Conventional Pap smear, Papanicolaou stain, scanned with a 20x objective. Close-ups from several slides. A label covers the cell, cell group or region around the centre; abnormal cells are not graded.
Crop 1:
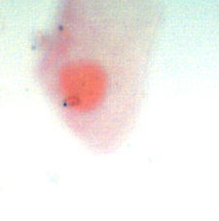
Interpretation: unsuitable for assessment.
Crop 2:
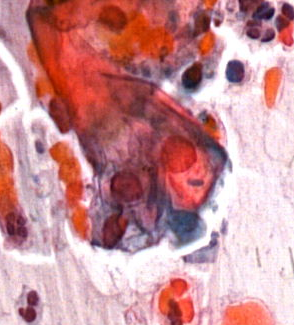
Read as unsuitable for assessment.
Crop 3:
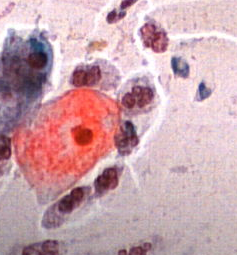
Read as negative for intraepithelial lesion or malignancy (NILM).
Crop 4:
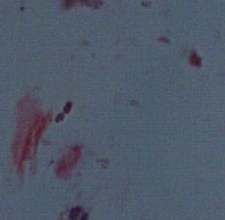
Read as unsuitable for assessment.
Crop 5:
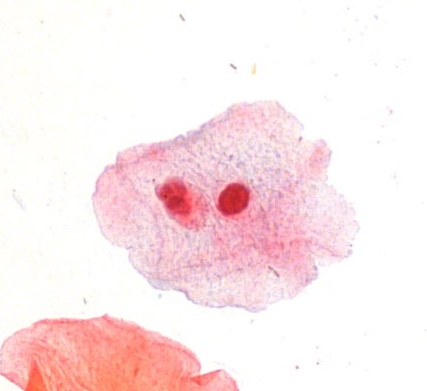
Negative for intraepithelial lesion or malignancy (NILM).
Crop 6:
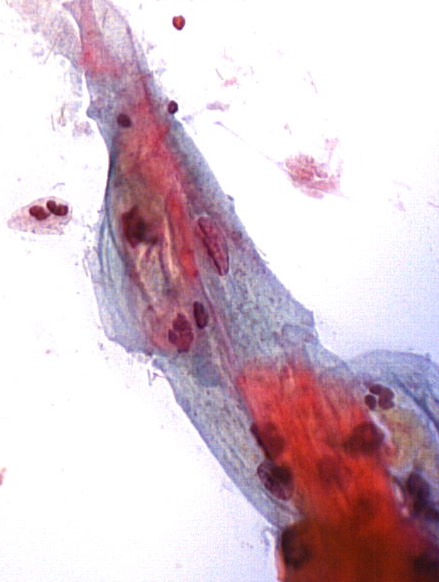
Classified as negative for intraepithelial lesion or malignancy (NILM).